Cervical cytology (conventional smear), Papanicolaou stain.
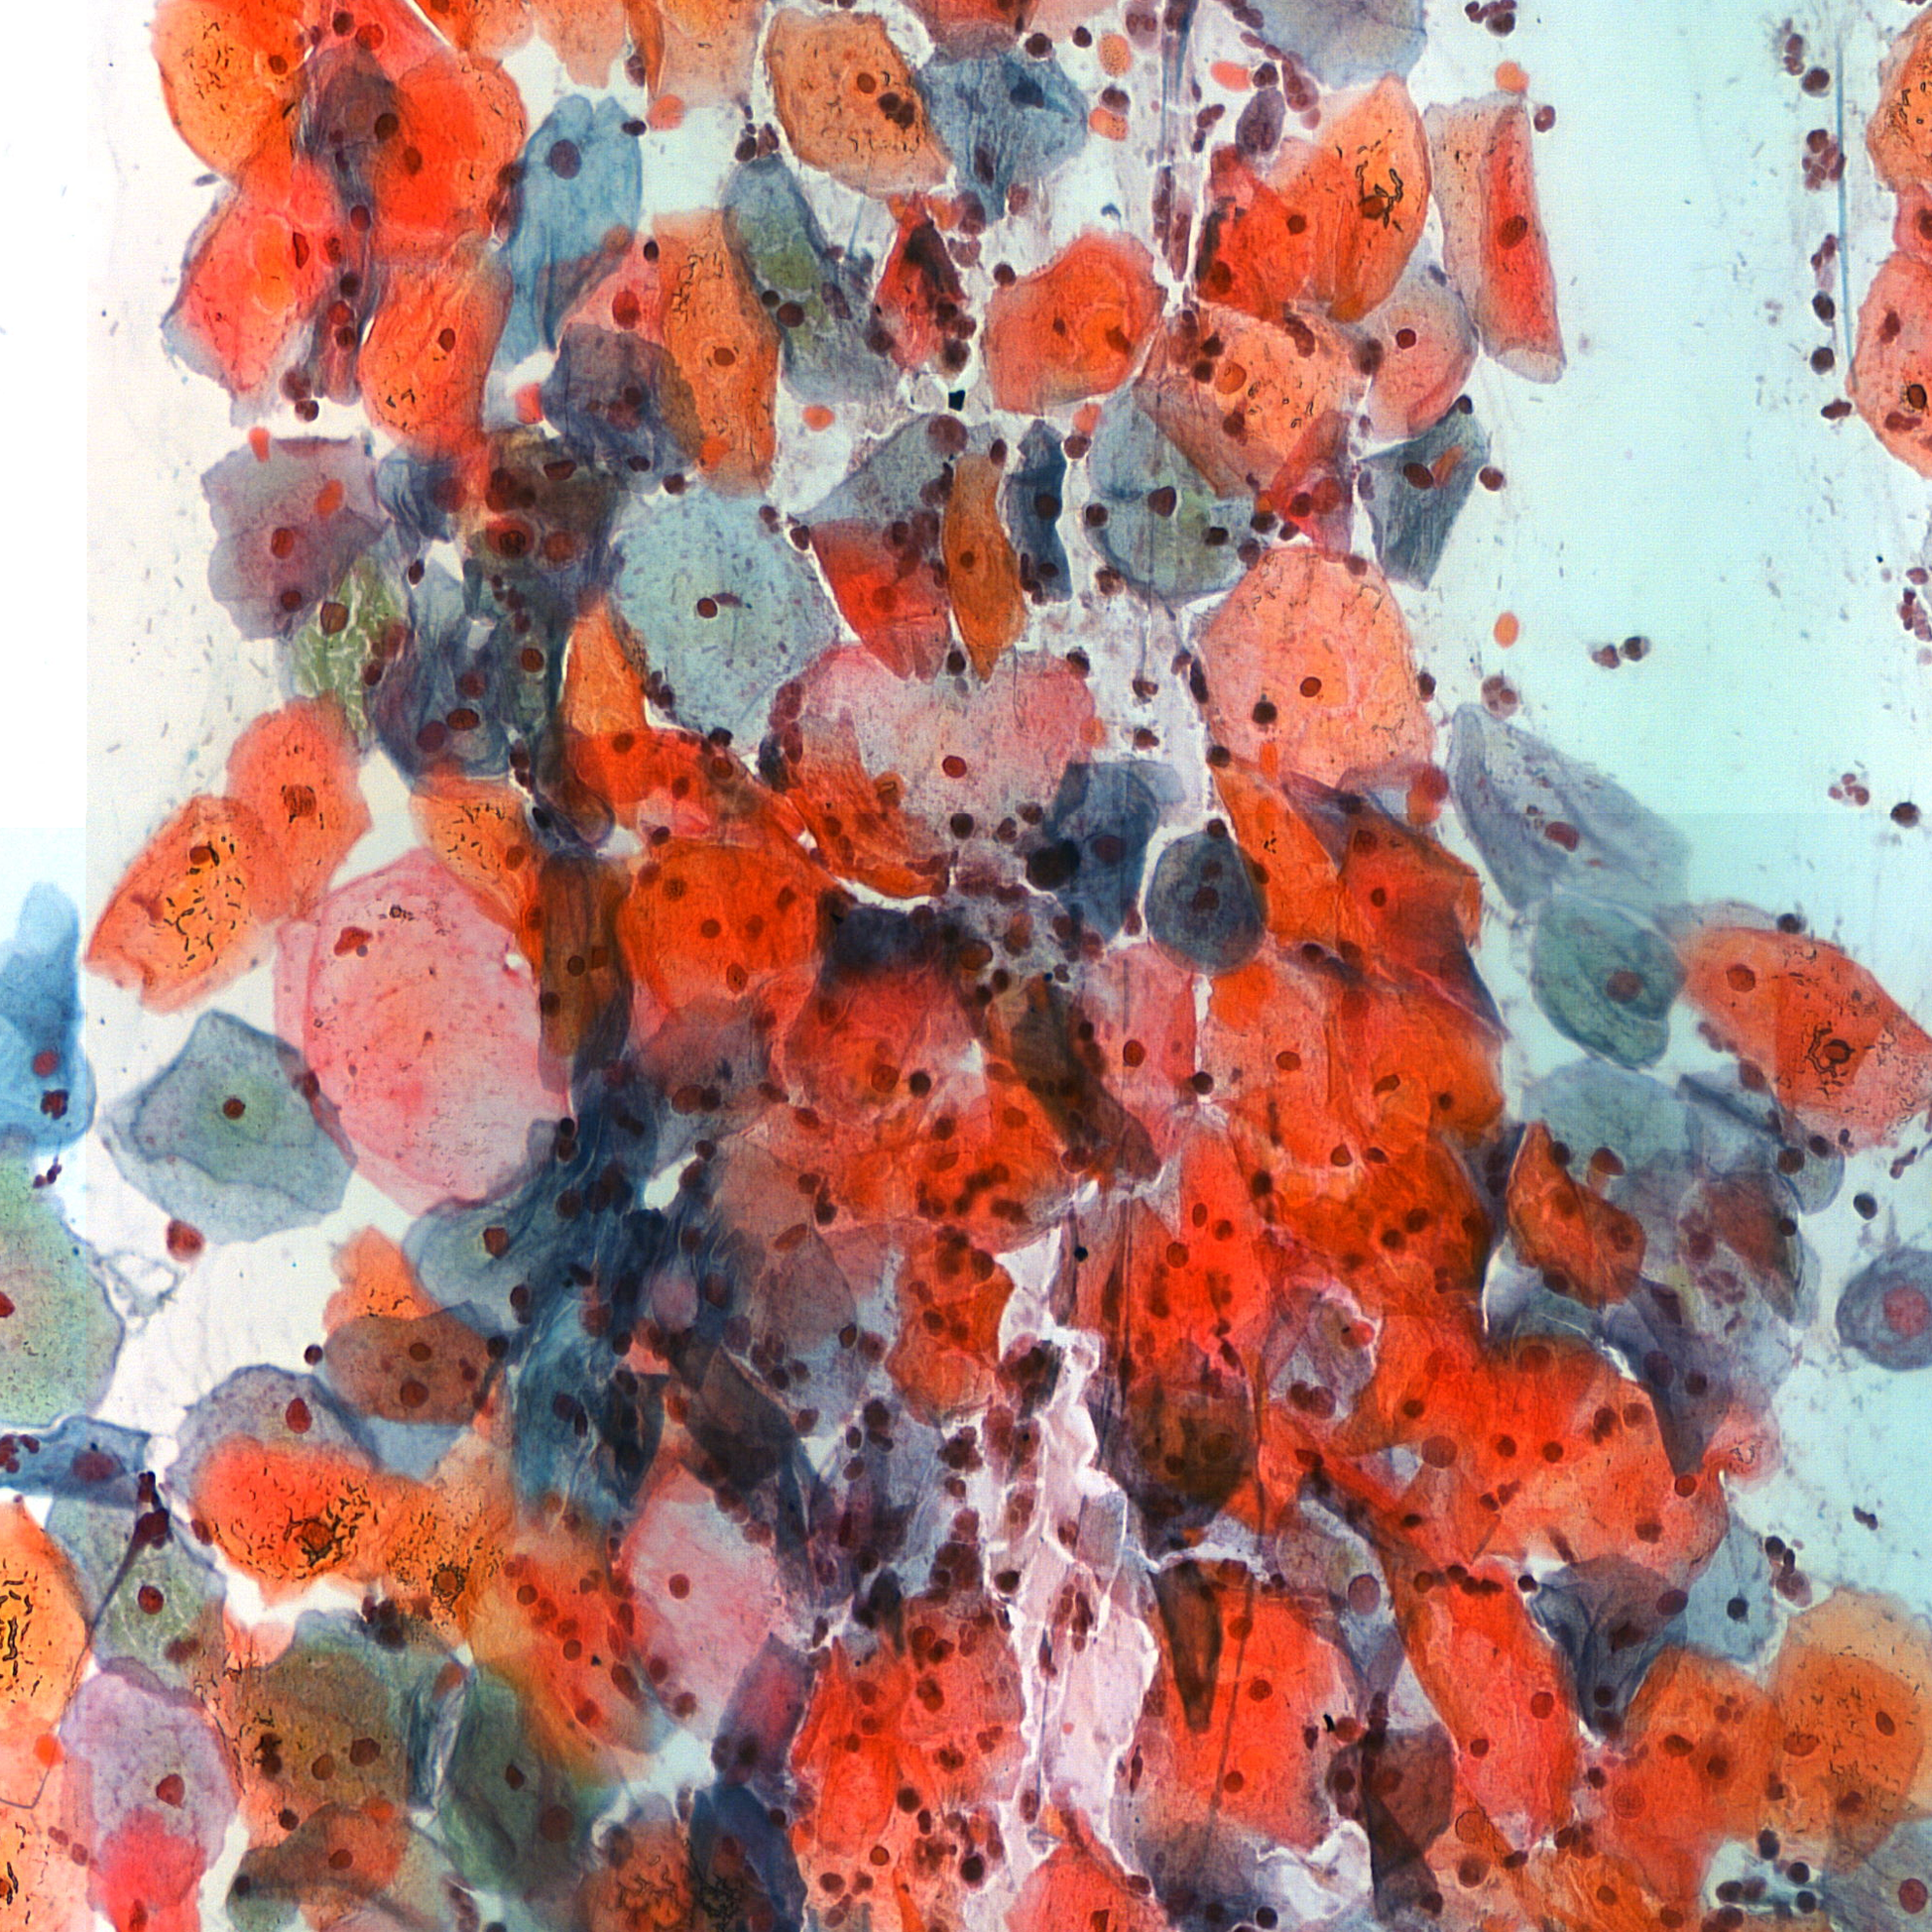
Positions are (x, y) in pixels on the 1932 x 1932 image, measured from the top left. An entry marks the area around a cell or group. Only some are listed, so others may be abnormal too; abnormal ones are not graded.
Normal cells (NILM): (996, 122); (350, 143); (811, 279); (1179, 468); (911, 495); (320, 539); (728, 606); (1013, 742); (1579, 910); (240, 1131); (1318, 1360); (1182, 1430); (1656, 1616); (355, 1698); (1189, 1870)